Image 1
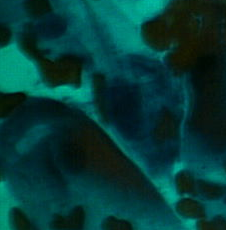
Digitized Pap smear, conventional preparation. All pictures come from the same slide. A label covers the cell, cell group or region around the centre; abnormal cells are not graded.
Interpretation: not interpretable.
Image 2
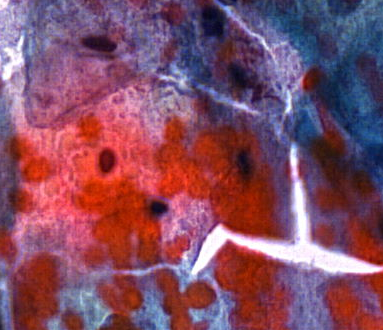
Seen here: not interpretable.
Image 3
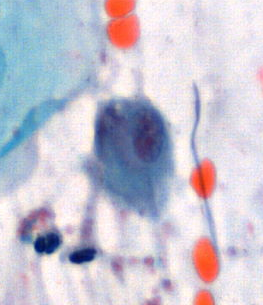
Interpretation: negative for intraepithelial lesion or malignancy (NILM).
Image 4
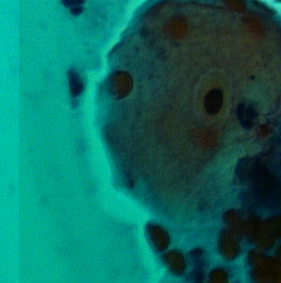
Seen here: negative for intraepithelial lesion or malignancy (NILM).